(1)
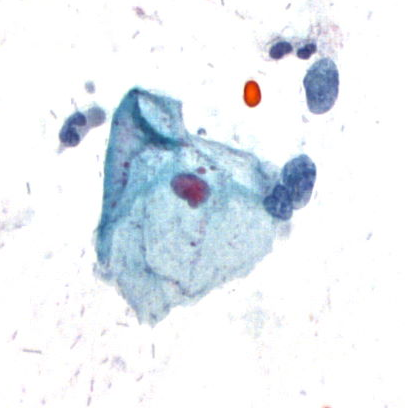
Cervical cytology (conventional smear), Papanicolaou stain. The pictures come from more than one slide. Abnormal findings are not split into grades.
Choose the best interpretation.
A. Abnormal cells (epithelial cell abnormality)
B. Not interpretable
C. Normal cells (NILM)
C. Normal cells (NILM)
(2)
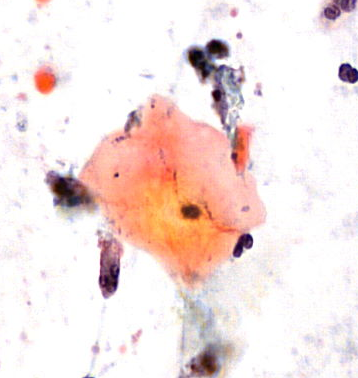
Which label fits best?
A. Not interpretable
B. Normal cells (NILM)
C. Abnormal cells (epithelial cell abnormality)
B. Normal cells (NILM)
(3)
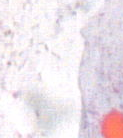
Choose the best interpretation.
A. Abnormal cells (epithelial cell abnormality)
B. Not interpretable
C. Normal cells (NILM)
B. Not interpretable